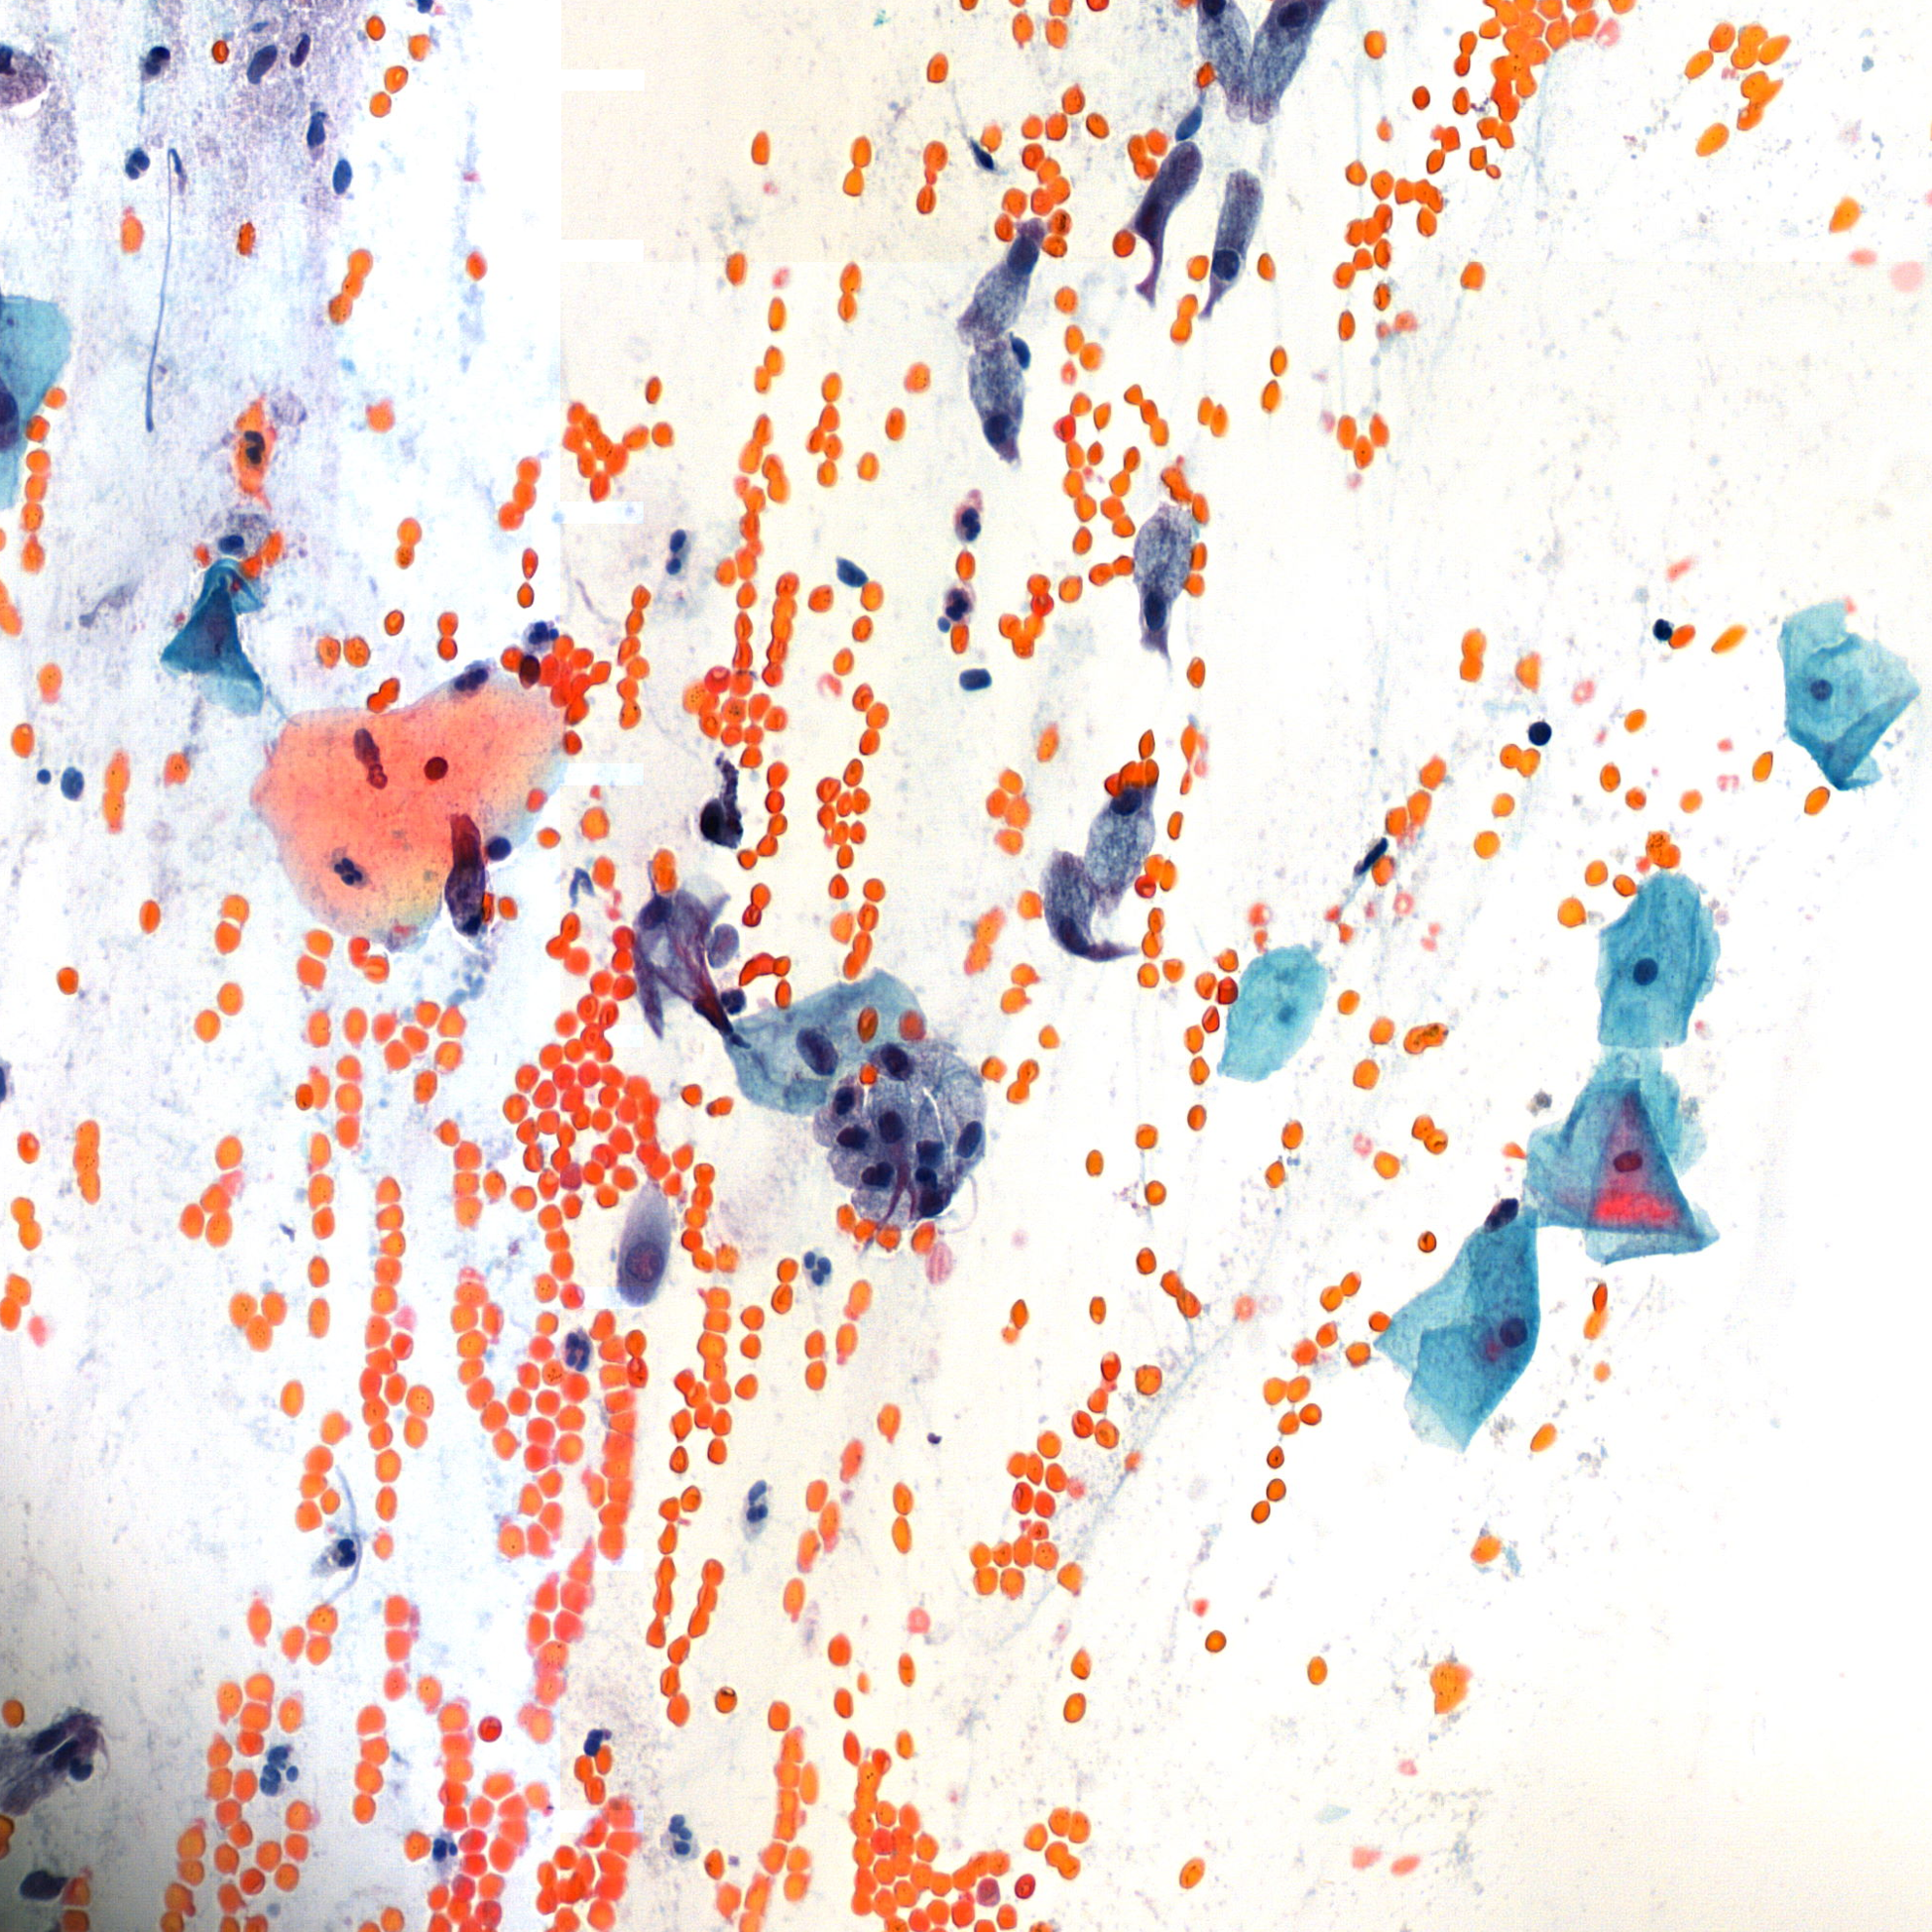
Cervical cytology (conventional smear), Papanicolaou stain.
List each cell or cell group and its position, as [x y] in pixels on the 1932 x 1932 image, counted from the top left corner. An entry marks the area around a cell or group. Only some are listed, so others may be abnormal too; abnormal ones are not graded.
- [1851 697]: normal cells (NILM)
- [399 817]: normal cells (NILM)
- [711 947]: normal cells (NILM)
- [1279 1011]: normal cells (NILM)
- [1466 1319]: normal cells (NILM)